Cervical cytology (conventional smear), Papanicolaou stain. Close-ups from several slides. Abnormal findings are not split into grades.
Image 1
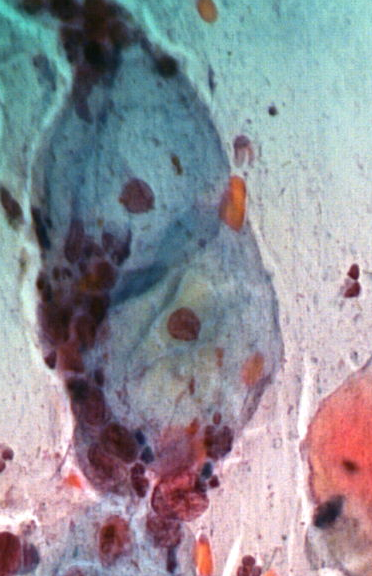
Screening result: normal, NILM
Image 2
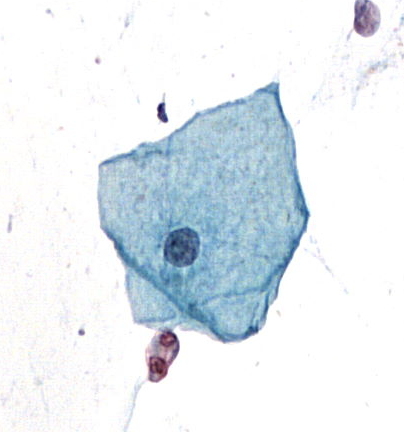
Screening result: normal, NILM
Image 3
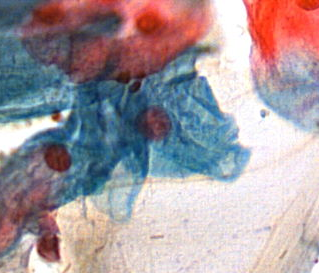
Screening result: normal, NILM
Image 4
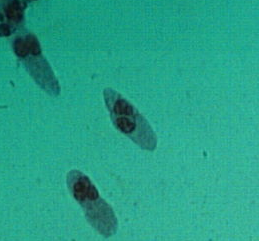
Screening result: normal, NILM
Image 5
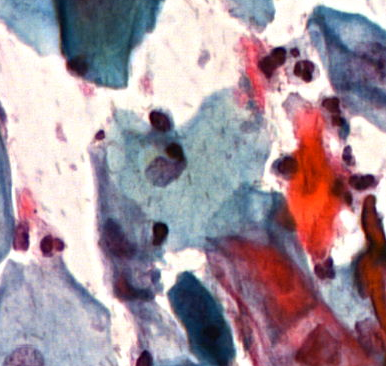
Screening result: normal, NILM
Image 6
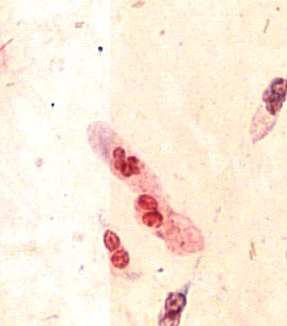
Screening result: abnormal cells (epithelial cell abnormality)
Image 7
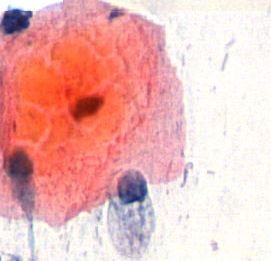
Screening result: normal, NILM
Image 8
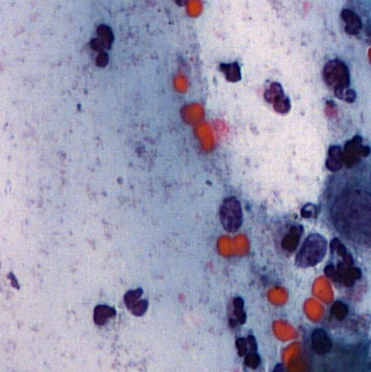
Screening result: unsuitable for assessment